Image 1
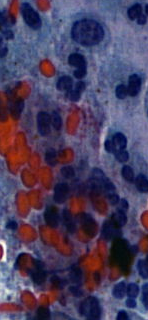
Cervical cytology (conventional smear), Papanicolaou stain.
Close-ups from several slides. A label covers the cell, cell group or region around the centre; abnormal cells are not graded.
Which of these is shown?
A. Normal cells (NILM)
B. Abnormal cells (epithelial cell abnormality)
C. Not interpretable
C. Not interpretable
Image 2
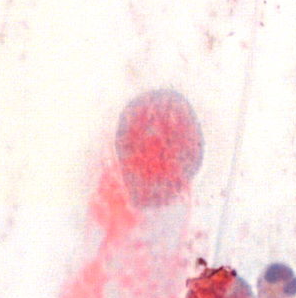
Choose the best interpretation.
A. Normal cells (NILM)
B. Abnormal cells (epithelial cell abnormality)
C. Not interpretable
C. Not interpretable